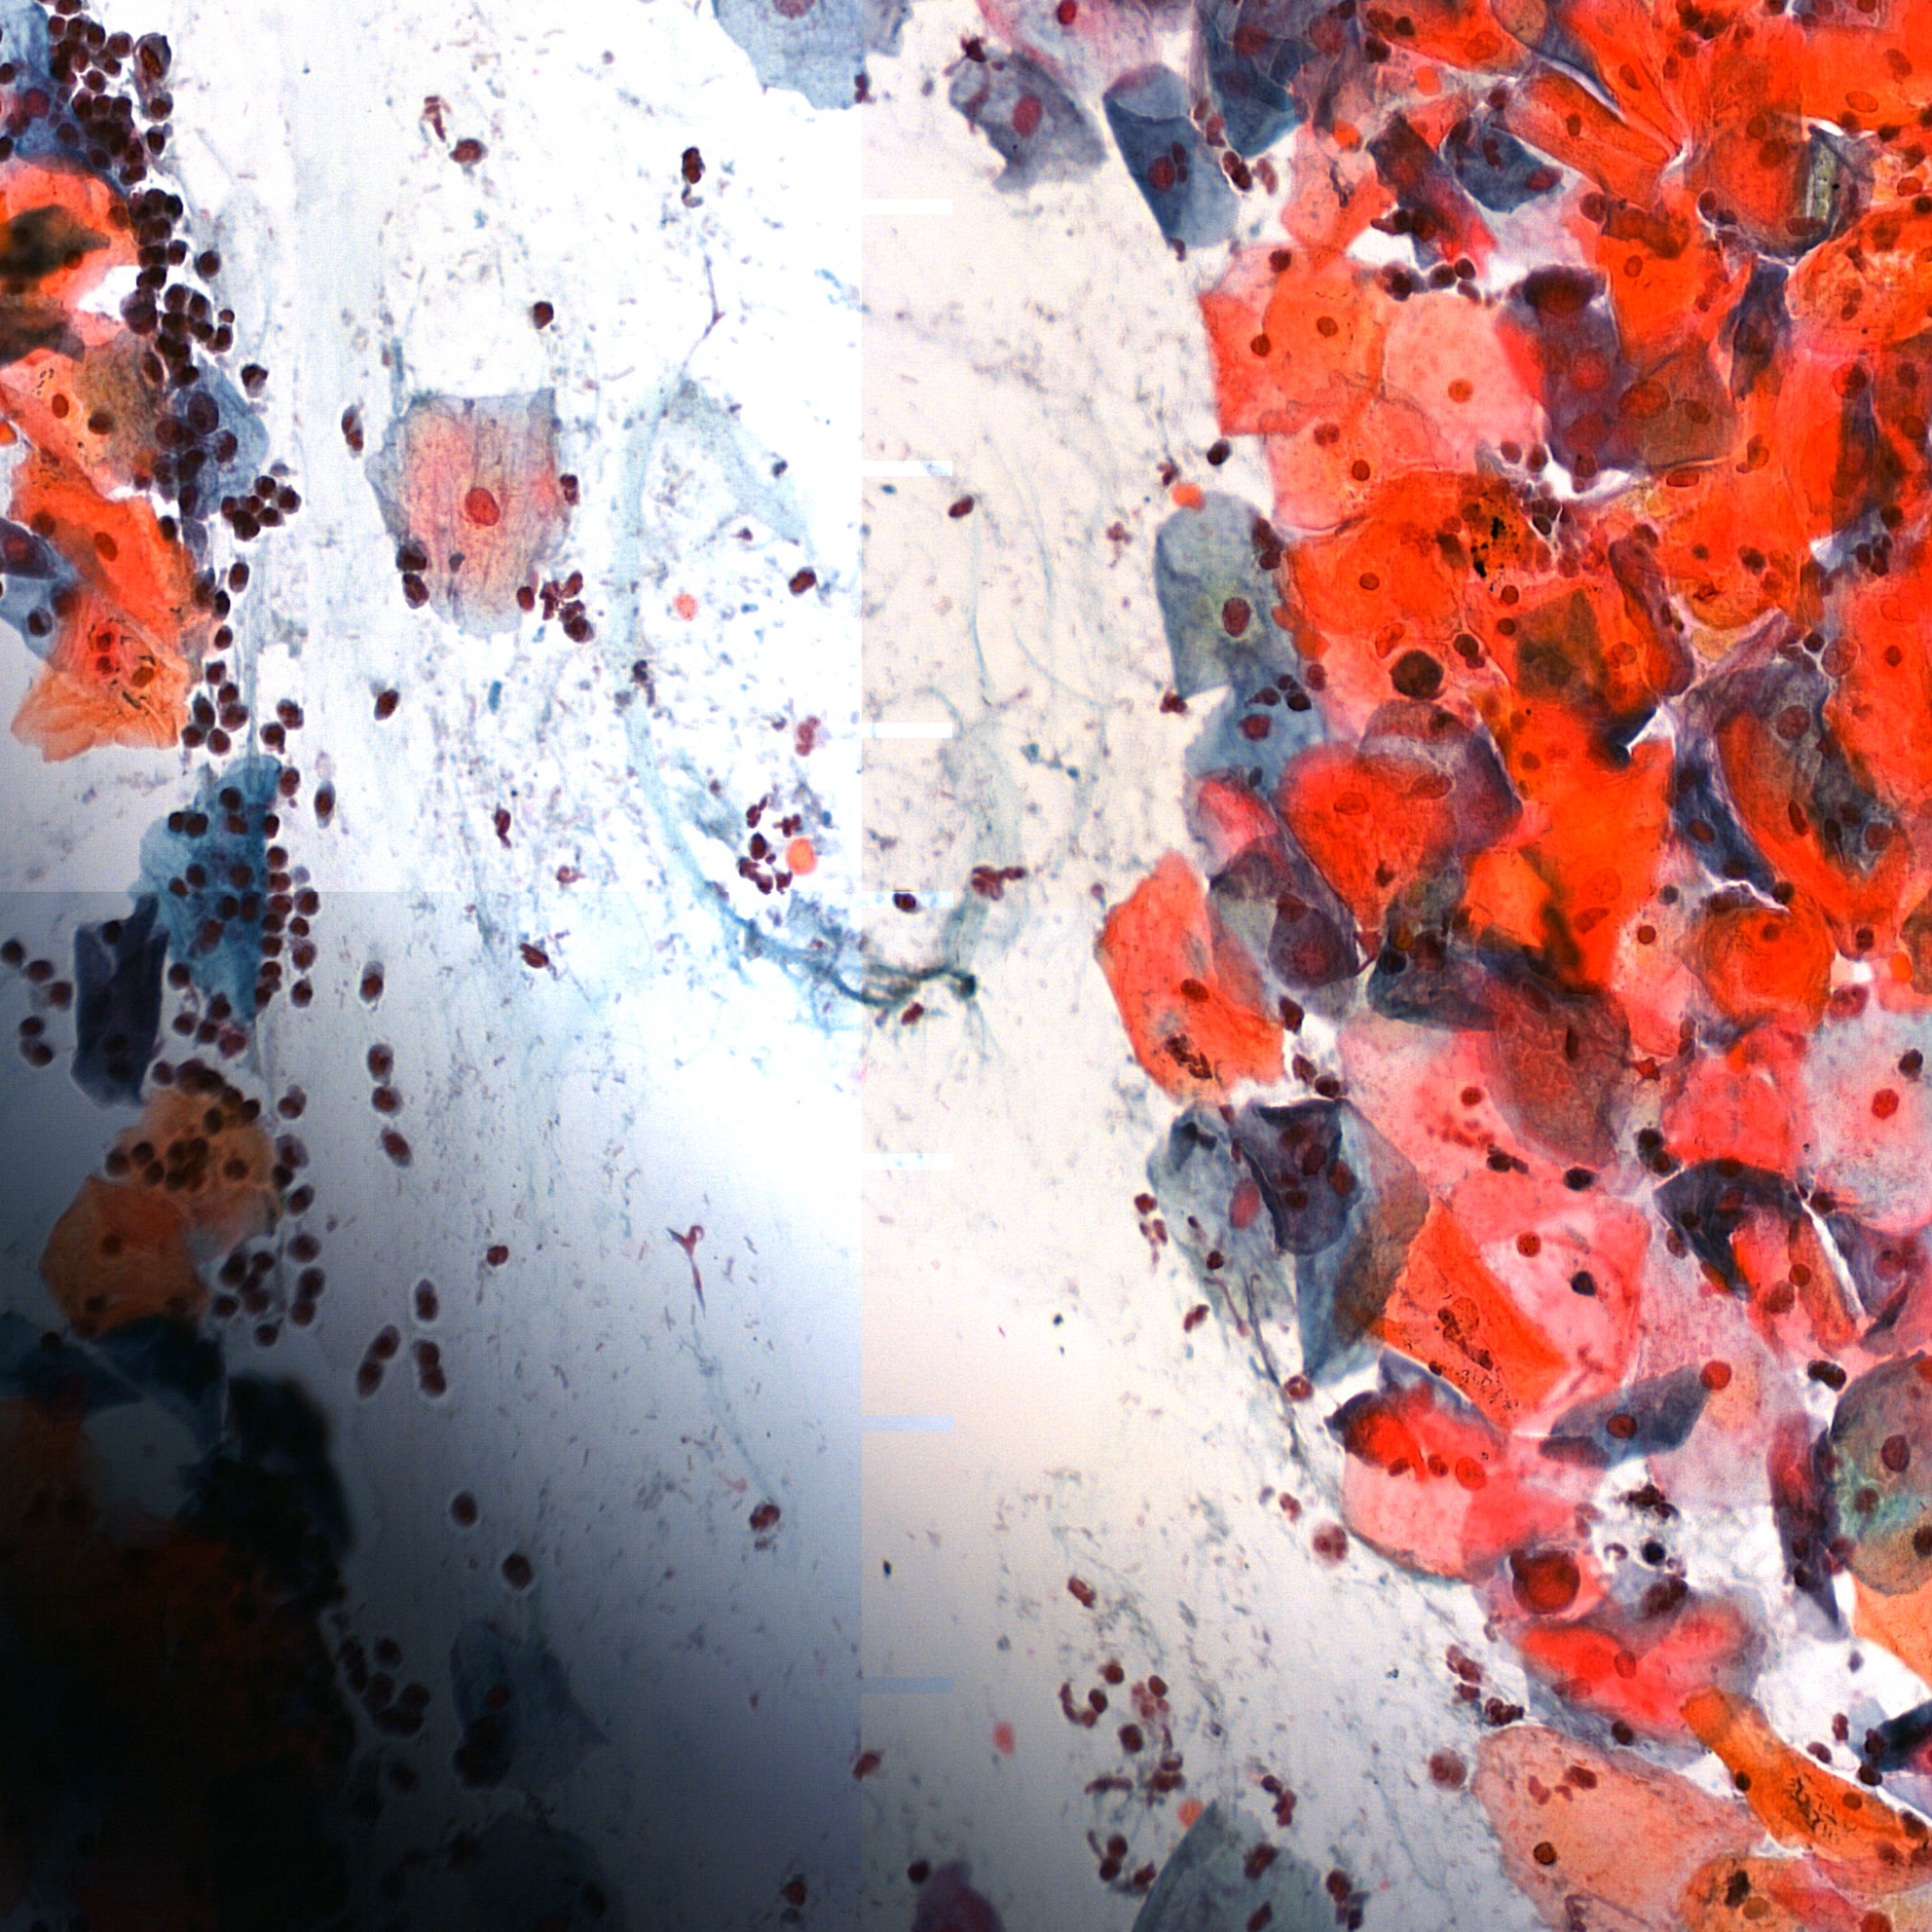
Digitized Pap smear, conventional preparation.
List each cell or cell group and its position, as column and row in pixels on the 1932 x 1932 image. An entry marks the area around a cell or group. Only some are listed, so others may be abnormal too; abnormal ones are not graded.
No epithelial abnormality (NILM): column 1177, row 167; column 471, row 509; column 1870, row 1119; column 1868, row 1482